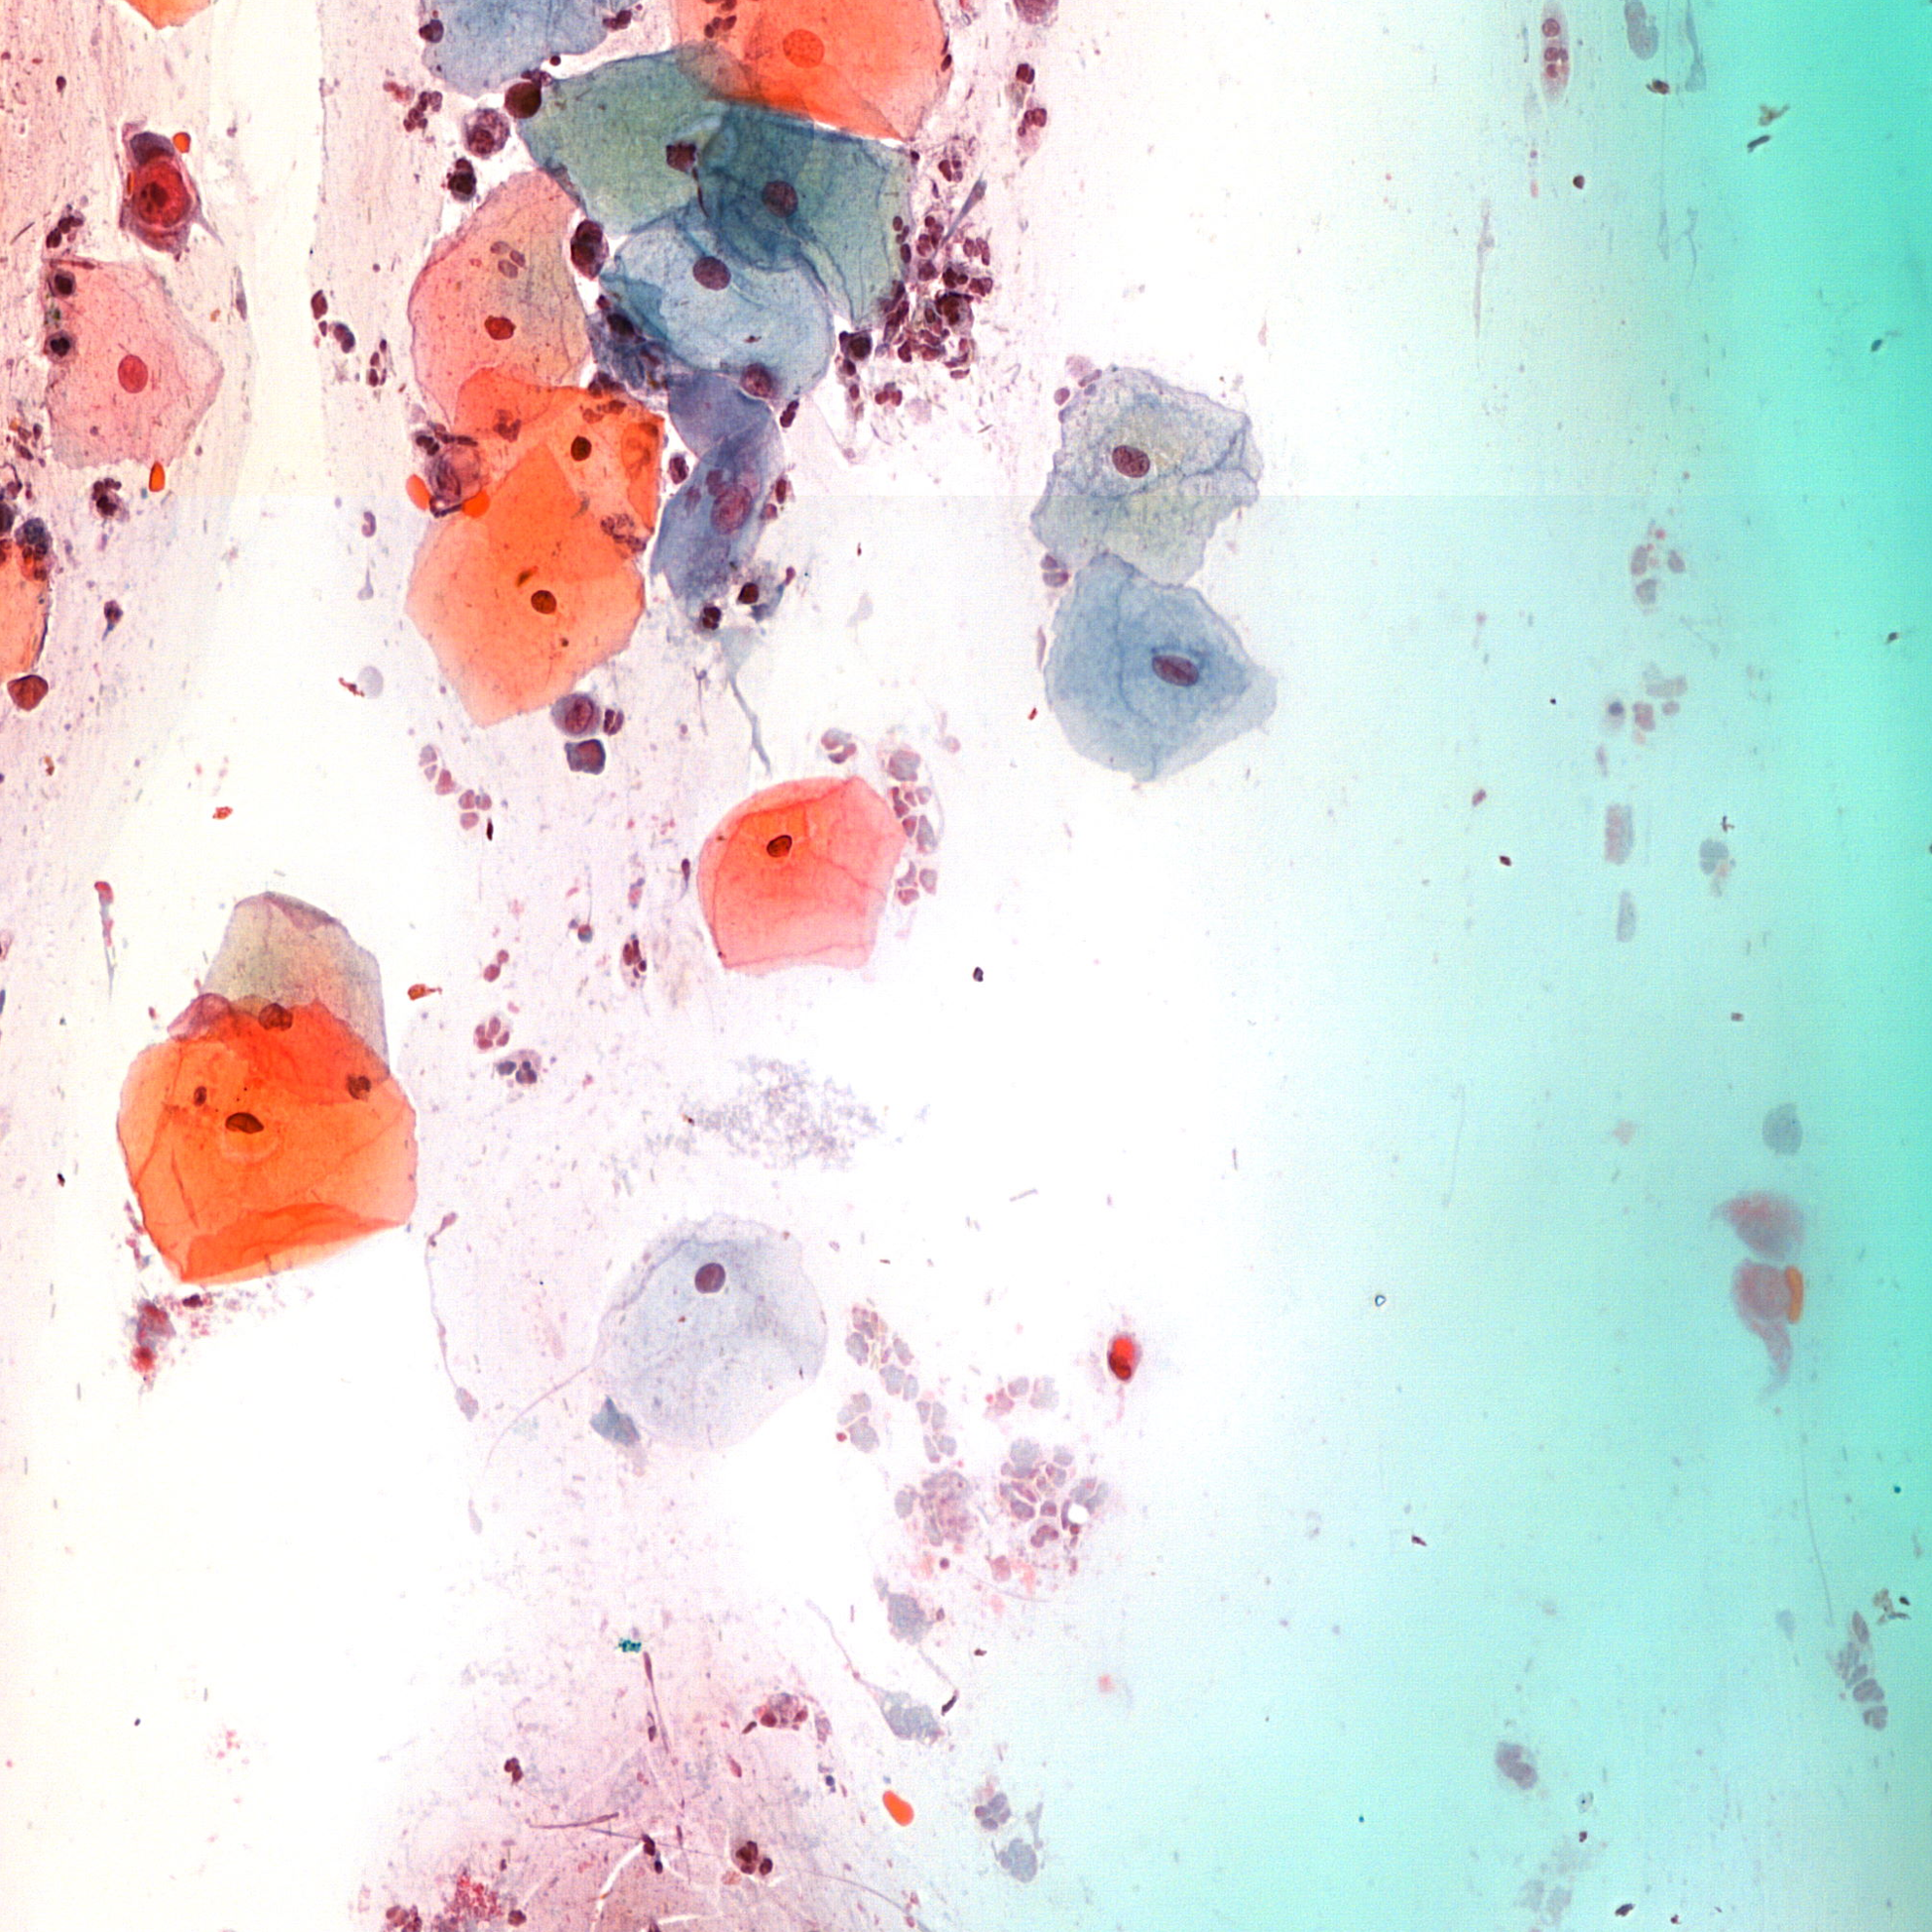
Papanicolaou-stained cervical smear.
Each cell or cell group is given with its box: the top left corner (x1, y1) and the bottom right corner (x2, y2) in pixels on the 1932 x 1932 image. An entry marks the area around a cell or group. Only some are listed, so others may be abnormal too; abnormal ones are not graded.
Negative for intraepithelial lesion or malignancy (NILM): x1=946, y1=280, x2=1358, y2=865; x1=118, y1=806, x2=478, y2=1136
Unsuitable for assessment: x1=1640, y1=0, x2=1932, y2=699